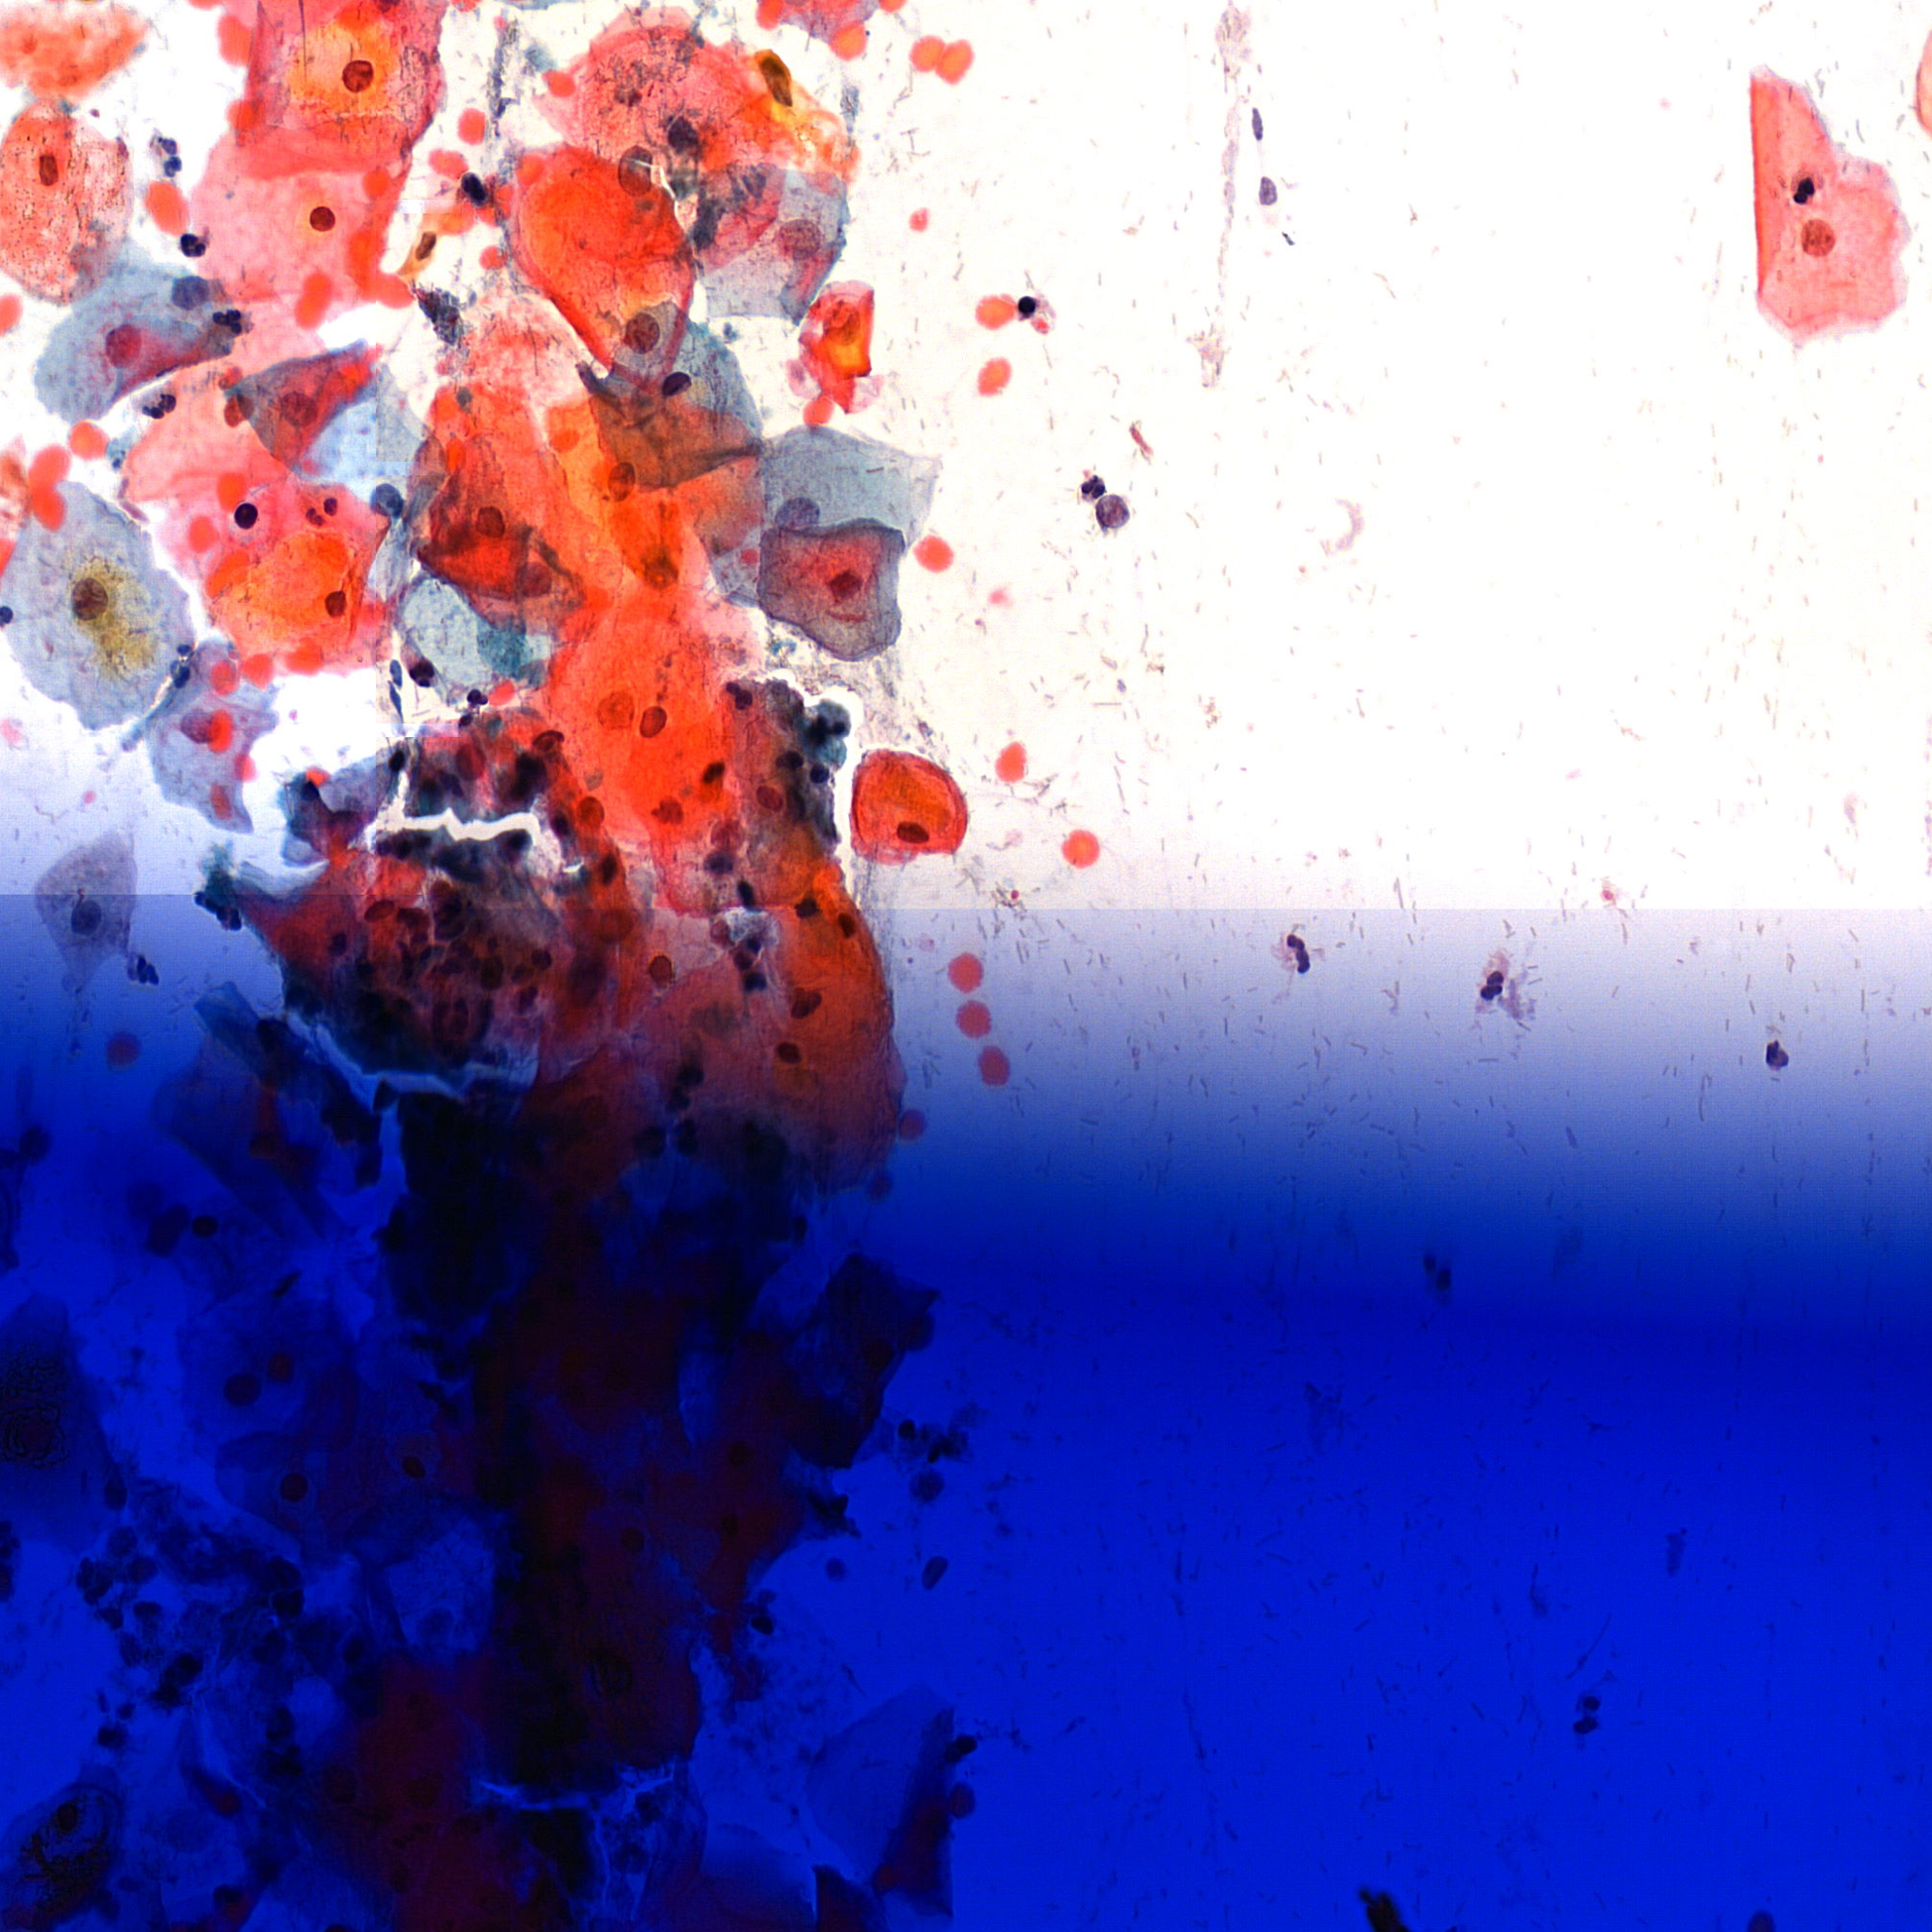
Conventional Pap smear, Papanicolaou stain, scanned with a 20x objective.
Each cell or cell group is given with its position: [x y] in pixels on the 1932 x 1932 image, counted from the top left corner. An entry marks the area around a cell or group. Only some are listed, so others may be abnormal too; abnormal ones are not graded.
- [1843 221]: normal, NILM
- [153 329]: normal, NILM
- [116 609]: normal, NILM